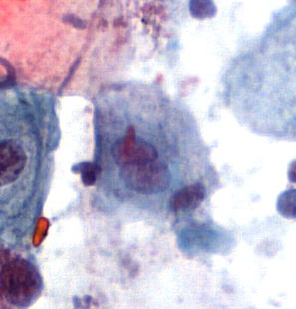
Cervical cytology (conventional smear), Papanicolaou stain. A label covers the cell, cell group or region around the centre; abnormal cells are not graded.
Read as abnormal epithelial cells.